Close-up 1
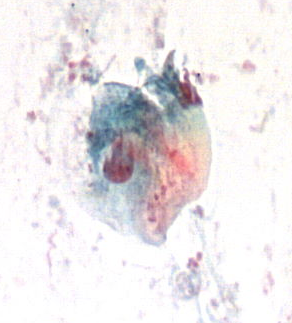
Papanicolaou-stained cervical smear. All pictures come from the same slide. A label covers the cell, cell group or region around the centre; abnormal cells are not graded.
Screening result: not interpretable
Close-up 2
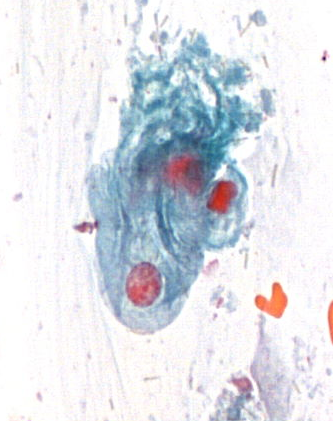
Screening result: normal, NILM